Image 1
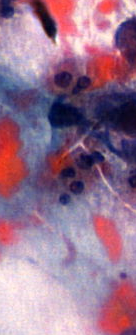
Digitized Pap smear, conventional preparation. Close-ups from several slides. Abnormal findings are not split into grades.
Read as abnormal cells (epithelial cell abnormality).
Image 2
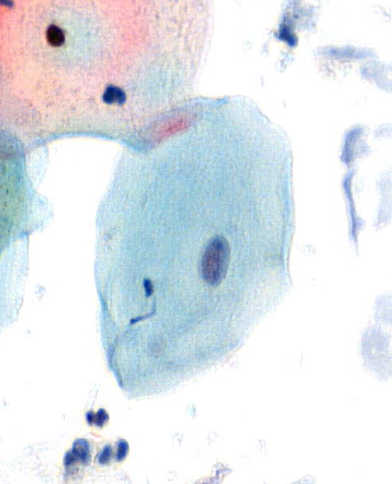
Read as normal, NILM.
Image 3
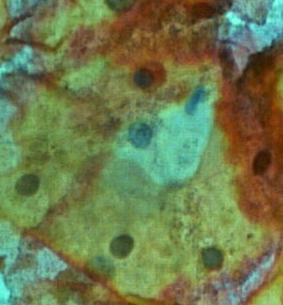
Interpretation: normal, NILM.
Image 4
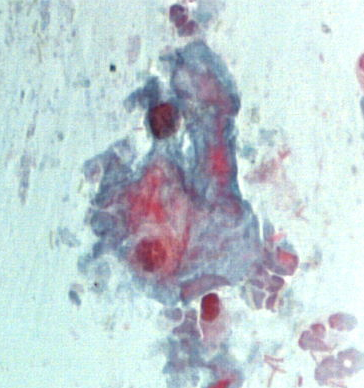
Interpretation: not interpretable.